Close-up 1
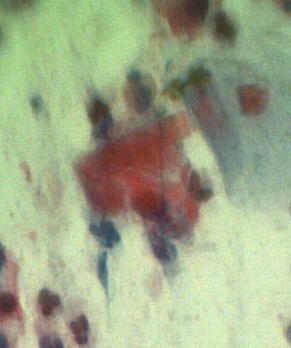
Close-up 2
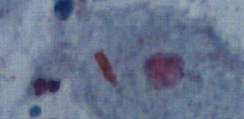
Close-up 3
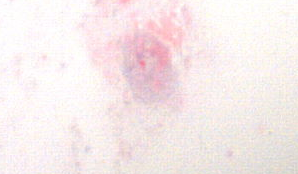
Cervical cytology (conventional smear), Papanicolaou stain.
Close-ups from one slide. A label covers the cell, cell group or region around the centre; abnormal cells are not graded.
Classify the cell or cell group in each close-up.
Close-up 1: not interpretable
Close-up 2: not interpretable
Close-up 3: not interpretable